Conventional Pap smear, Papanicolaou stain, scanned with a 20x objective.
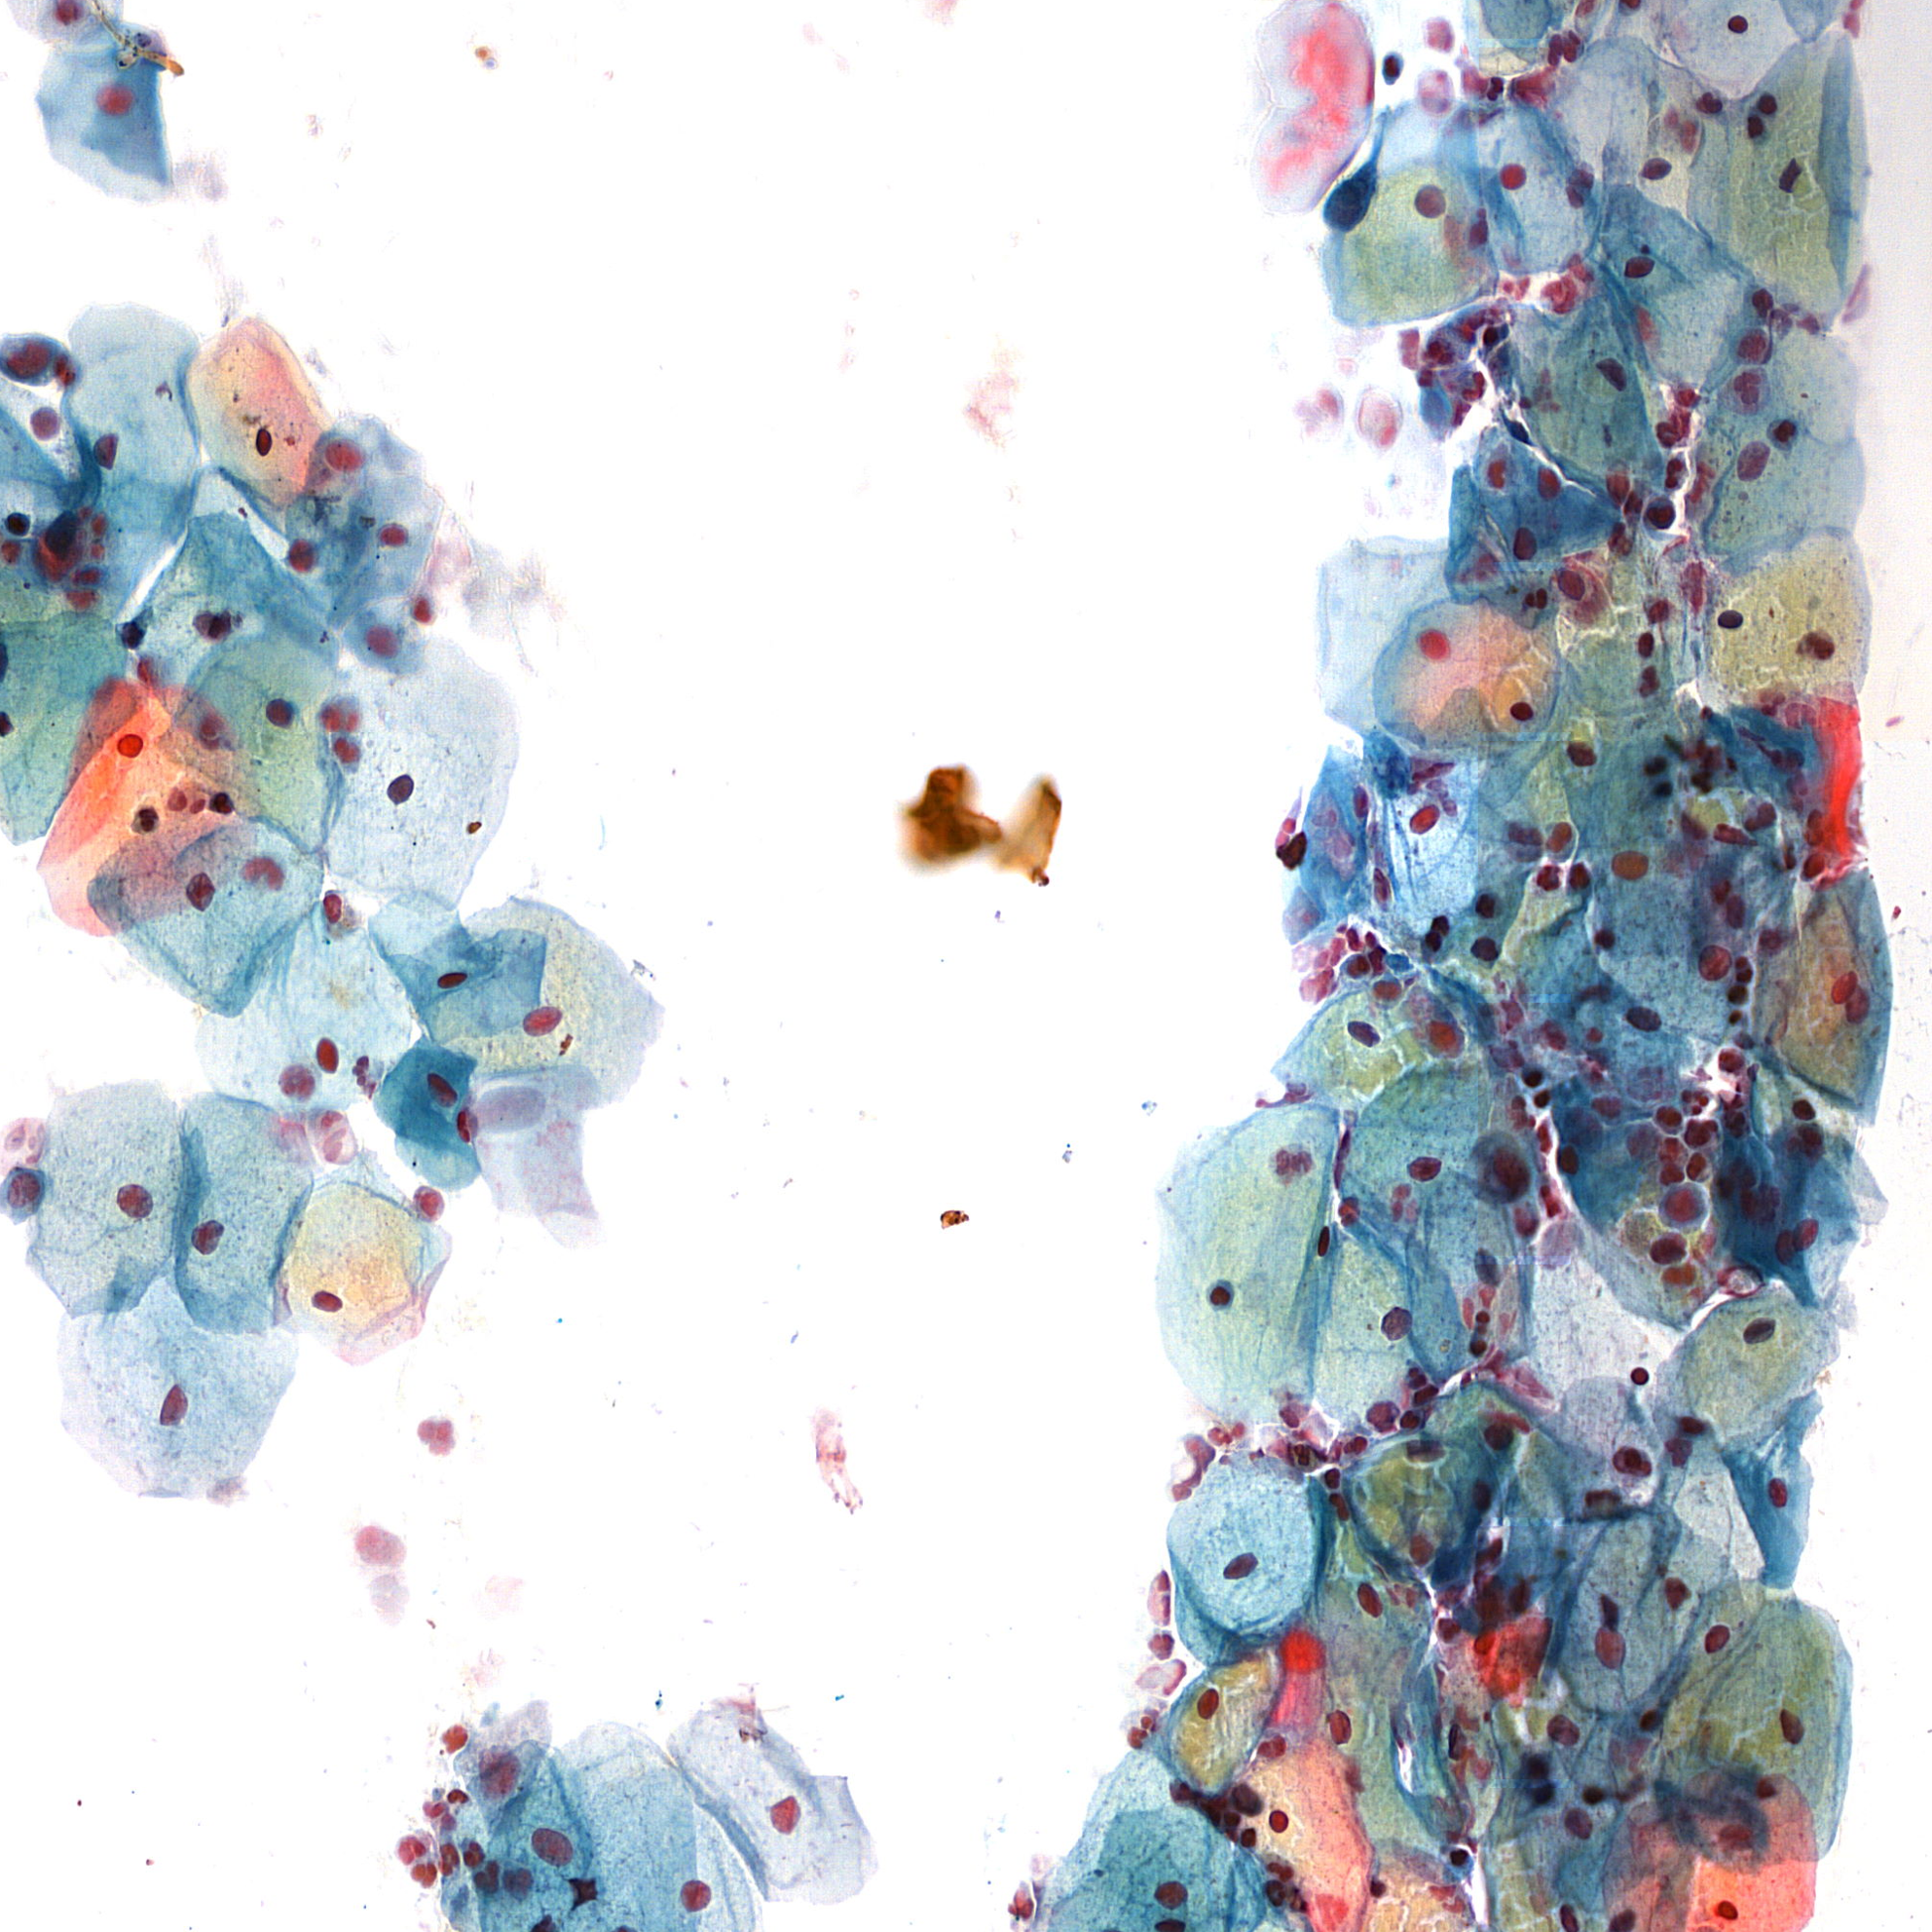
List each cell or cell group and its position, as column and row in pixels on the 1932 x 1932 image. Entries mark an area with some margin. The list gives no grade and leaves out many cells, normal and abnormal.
Abnormal cells (epithelial cell abnormality): column 579, row 1812
Negative for intraepithelial lesion or malignancy (NILM): column 1399, row 262; column 459, row 975; column 1783, row 1185; column 1556, row 1468; column 1789, row 1549; column 1556, row 1632; column 1163, row 1845